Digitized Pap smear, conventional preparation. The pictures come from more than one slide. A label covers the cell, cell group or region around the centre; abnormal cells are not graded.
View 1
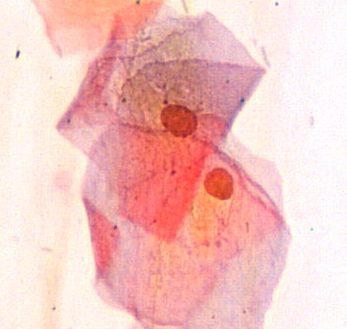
Screening result: no epithelial abnormality (NILM)
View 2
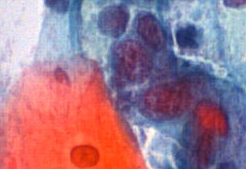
Screening result: abnormal epithelial cells
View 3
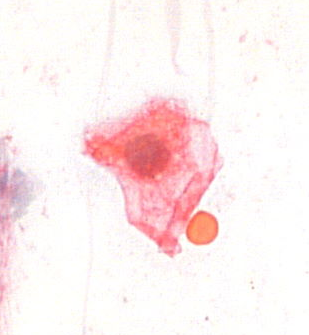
Screening result: no epithelial abnormality (NILM)